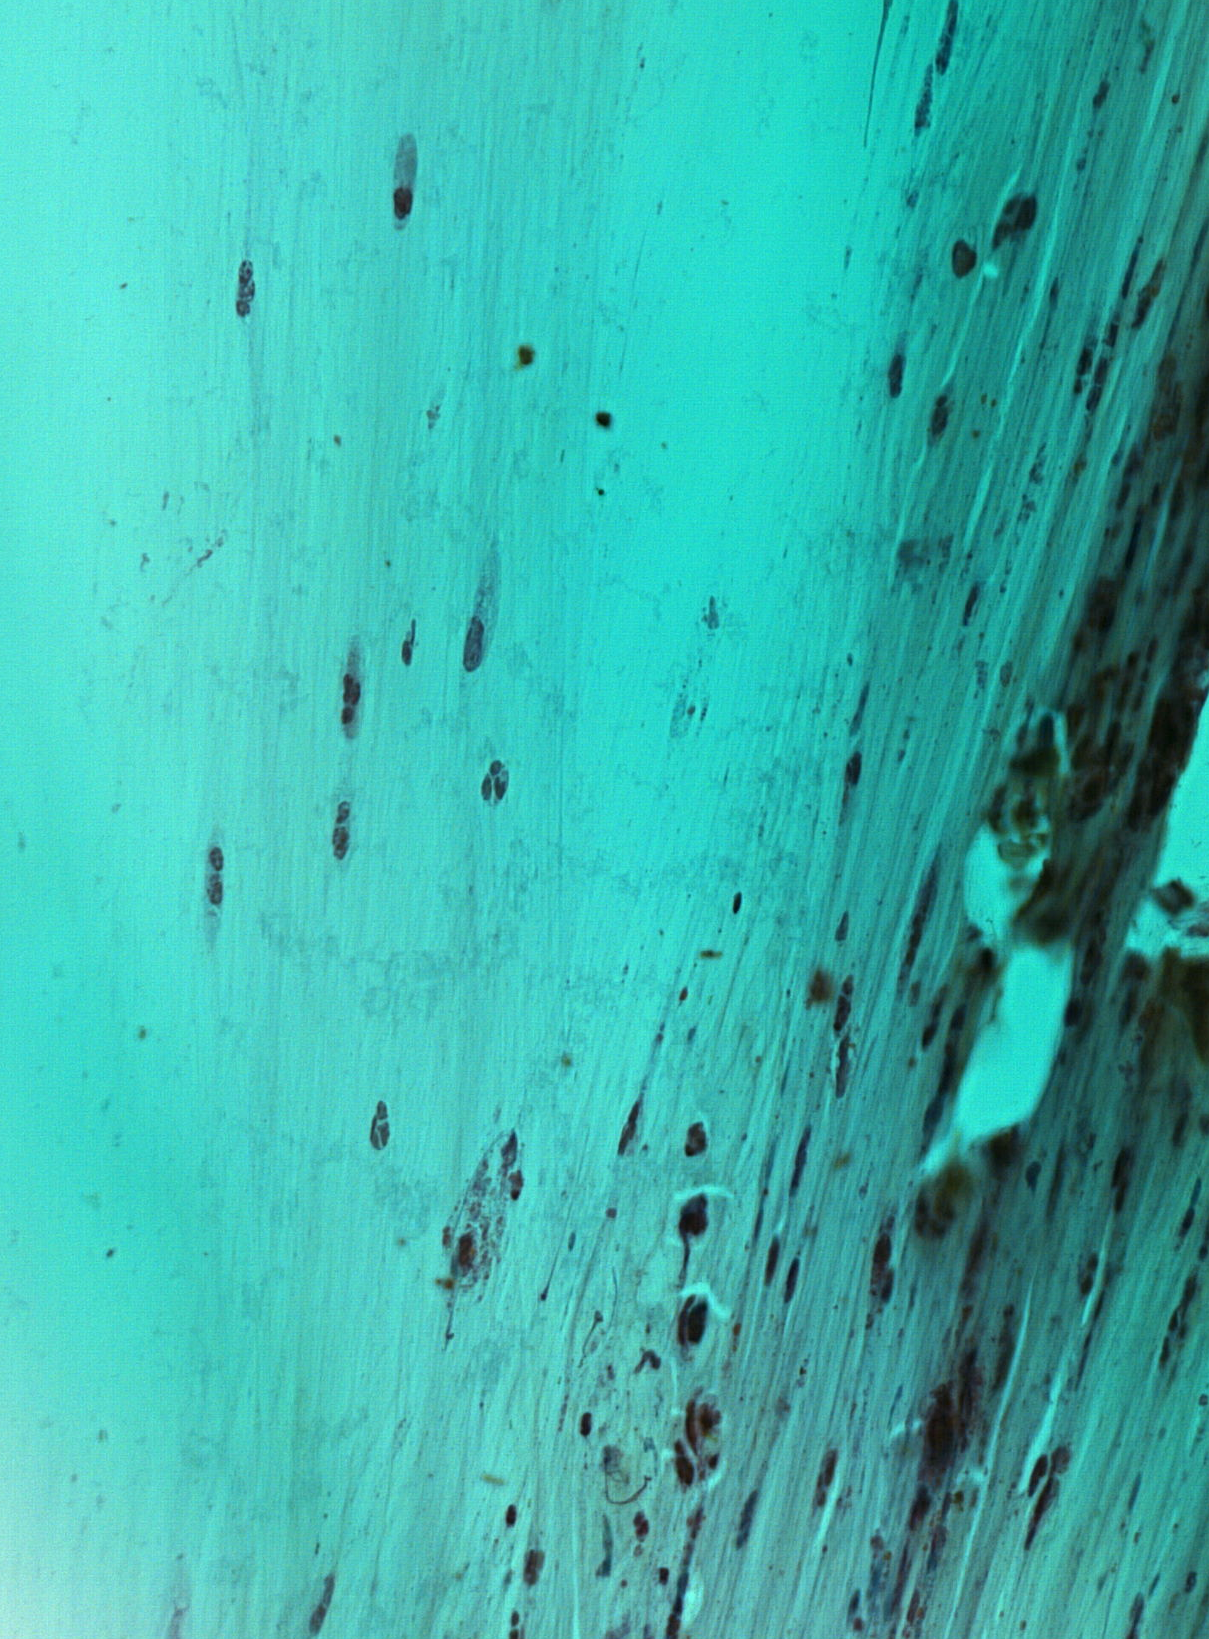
Conventional Pap smear, Papanicolaou stain, scanned with a 20x objective.
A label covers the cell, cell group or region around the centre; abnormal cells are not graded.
Not suitable for evaluation.